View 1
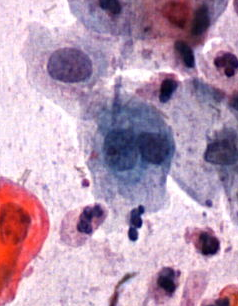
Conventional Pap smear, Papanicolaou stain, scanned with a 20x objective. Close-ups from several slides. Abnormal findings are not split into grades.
{"screening_result": "abnormal cells (epithelial cell abnormality)"}
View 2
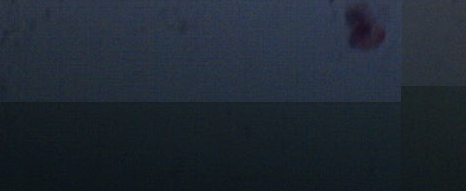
{"screening_result": "not interpretable"}
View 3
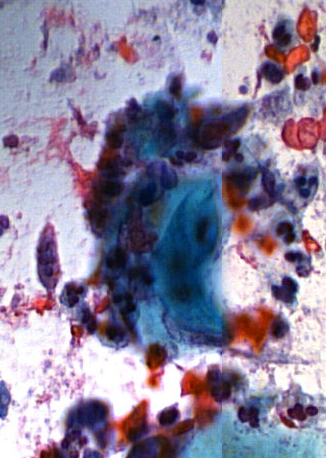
{"screening_result": "not interpretable"}
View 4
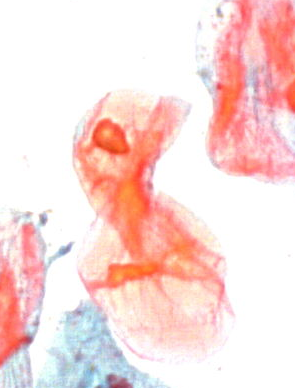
{"screening_result": "normal cells (NILM)"}
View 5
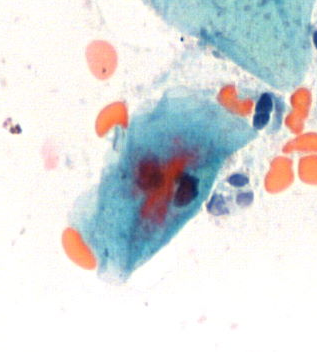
{"screening_result": "normal cells (NILM)"}
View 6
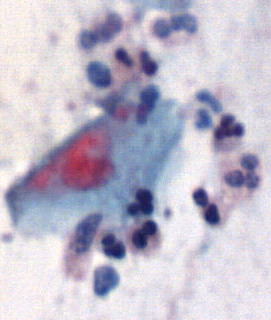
{"screening_result": "abnormal cells (epithelial cell abnormality)"}
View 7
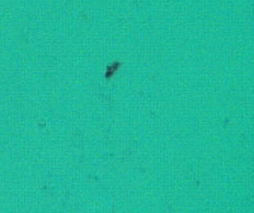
{"screening_result": "not interpretable"}
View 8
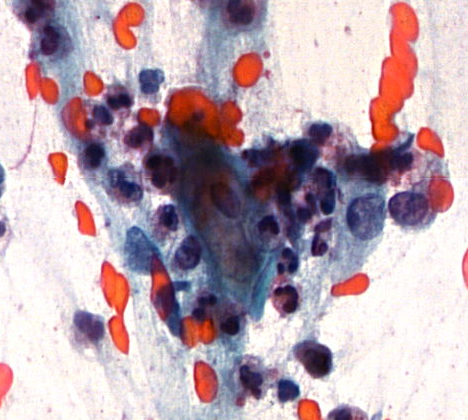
{"screening_result": "abnormal cells (epithelial cell abnormality)"}